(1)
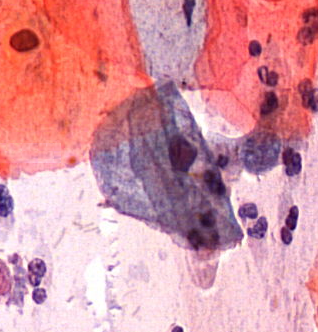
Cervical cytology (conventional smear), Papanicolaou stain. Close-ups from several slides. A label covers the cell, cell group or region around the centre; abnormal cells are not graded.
Screening result: no epithelial abnormality (NILM)
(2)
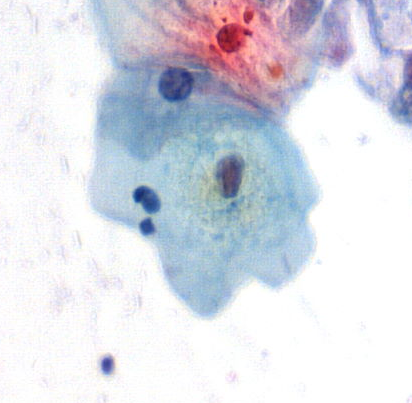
Screening result: no epithelial abnormality (NILM)
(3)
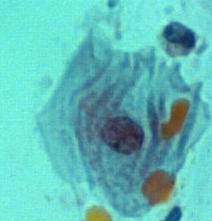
Screening result: no epithelial abnormality (NILM)
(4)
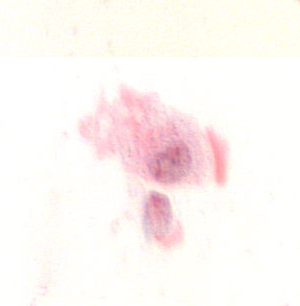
Screening result: not suitable for evaluation
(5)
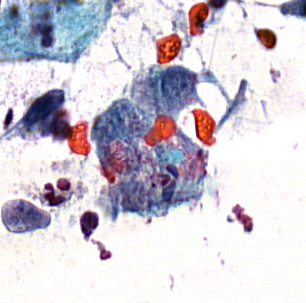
Screening result: not suitable for evaluation
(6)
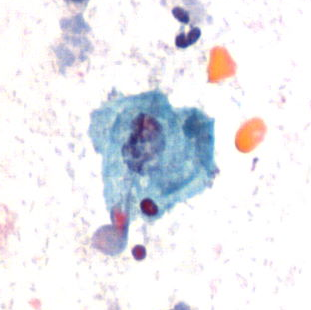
Screening result: no epithelial abnormality (NILM)
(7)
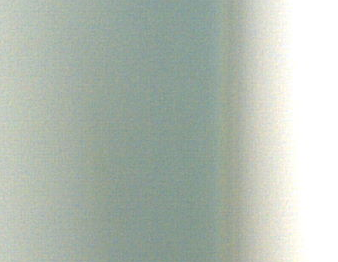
Screening result: not suitable for evaluation
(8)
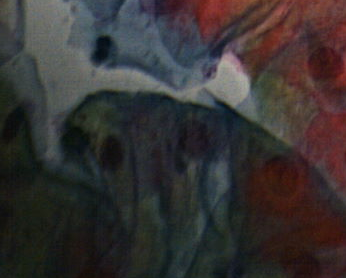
Screening result: not suitable for evaluation